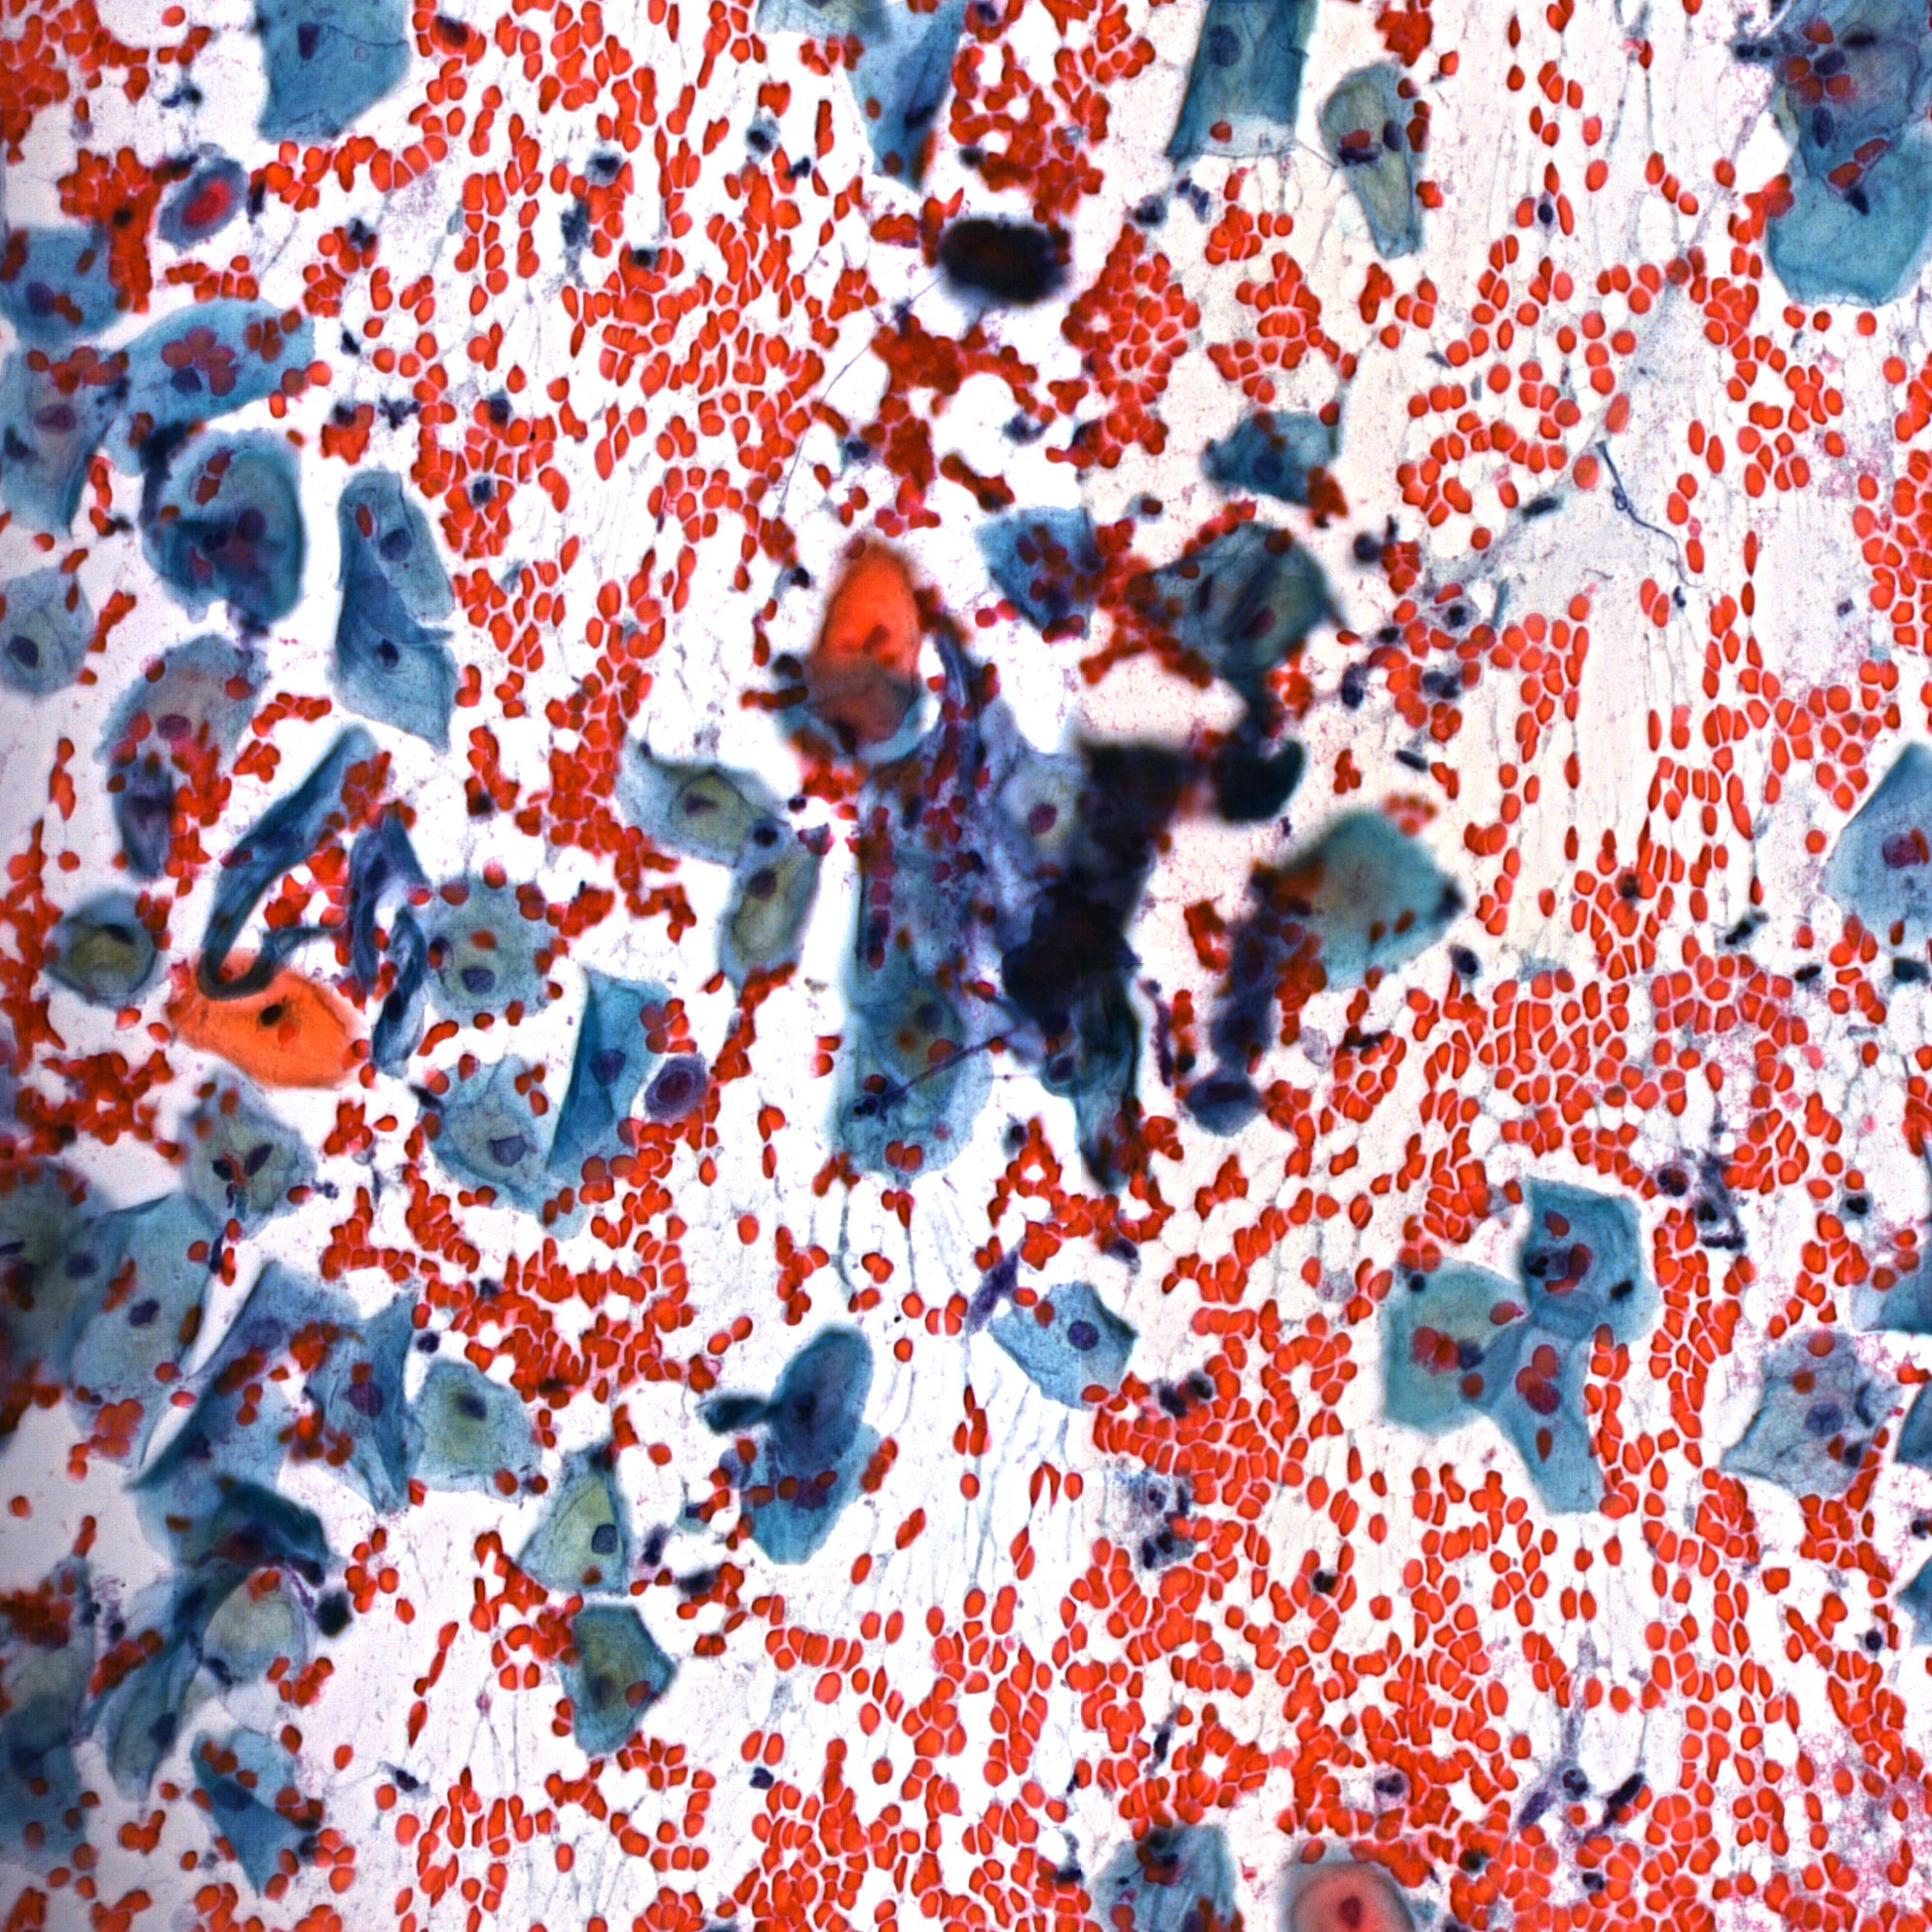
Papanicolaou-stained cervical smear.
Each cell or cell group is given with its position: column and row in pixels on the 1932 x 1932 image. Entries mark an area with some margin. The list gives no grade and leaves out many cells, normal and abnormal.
Negative for intraepithelial lesion or malignancy (NILM): column 1248, row 56; column 333, row 65; column 1836, row 85; column 1386, row 163; column 1834, row 228; column 1269, row 456; column 501, row 464; column 1157, row 590; column 394, row 605; column 49, row 637; column 257, row 1026; column 1455, row 1179; column 1627, row 1256; column 1437, row 1348; column 807, row 1452; column 592, row 1515; column 254, row 1787